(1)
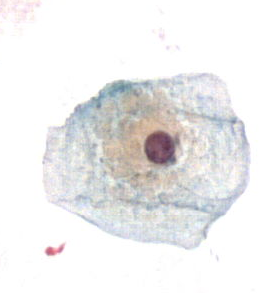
Digitized Pap smear, conventional preparation.
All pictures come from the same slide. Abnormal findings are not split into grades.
{"screening_result": "normal cells (NILM)"}
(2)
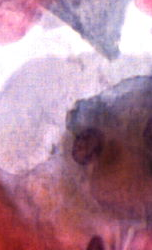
{"screening_result": "normal cells (NILM)"}
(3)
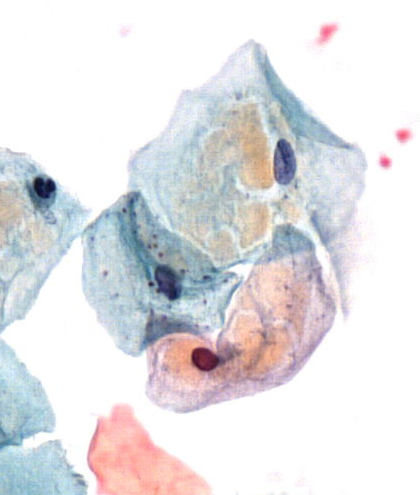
{"screening_result": "normal cells (NILM)"}
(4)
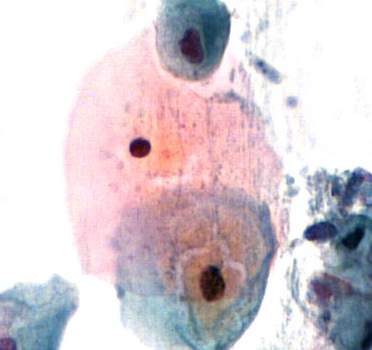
{"screening_result": "normal cells (NILM)"}